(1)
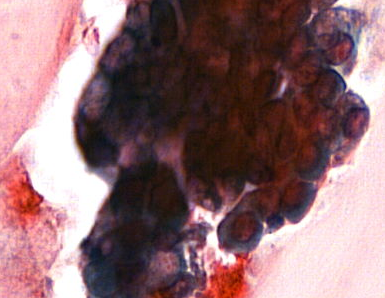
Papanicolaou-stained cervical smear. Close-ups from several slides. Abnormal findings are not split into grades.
Epithelial cell abnormality.
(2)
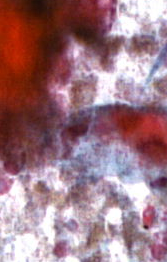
Read as not suitable for evaluation.
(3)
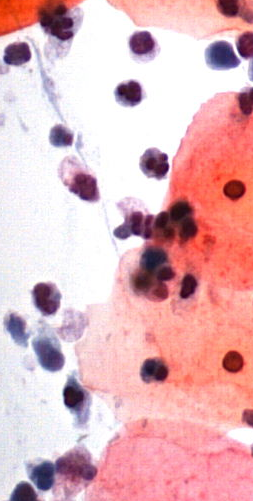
Read as normal, NILM.
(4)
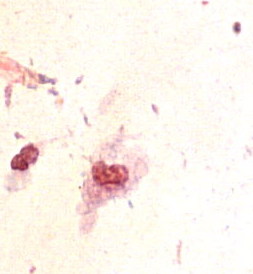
Classified as epithelial cell abnormality.
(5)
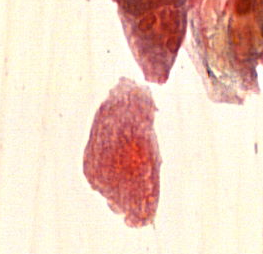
Classified as not suitable for evaluation.